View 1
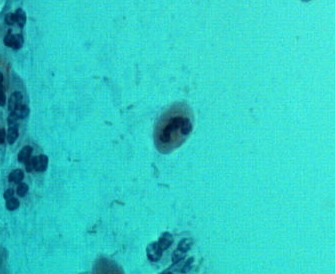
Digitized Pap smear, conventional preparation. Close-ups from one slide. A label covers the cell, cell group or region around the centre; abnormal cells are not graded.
Not interpretable.
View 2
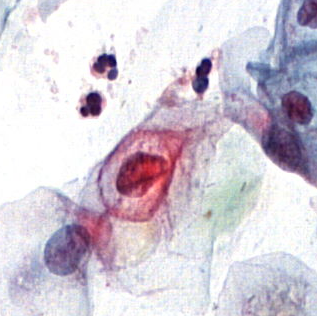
Classified as epithelial cell abnormality.
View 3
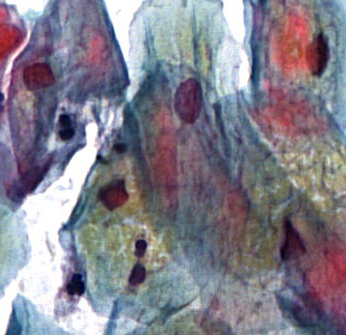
Interpretation: normal, NILM.
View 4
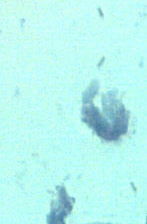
Interpretation: not interpretable.